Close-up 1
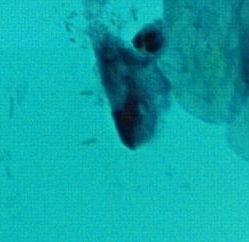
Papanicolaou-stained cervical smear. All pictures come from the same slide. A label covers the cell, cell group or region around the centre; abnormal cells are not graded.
Screening result: not interpretable
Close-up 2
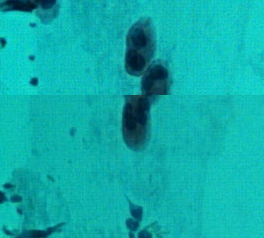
Screening result: not interpretable
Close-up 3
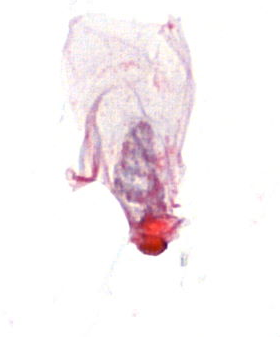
Screening result: abnormal epithelial cells
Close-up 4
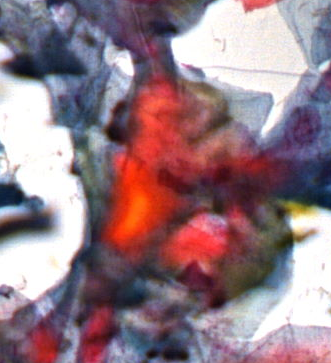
Screening result: not interpretable
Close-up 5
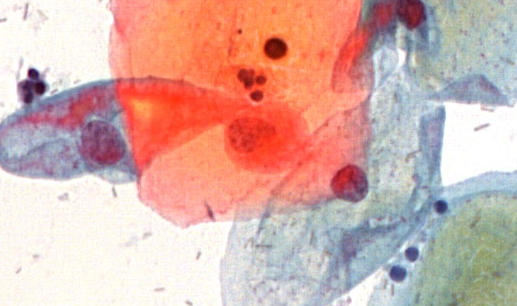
Screening result: normal, NILM
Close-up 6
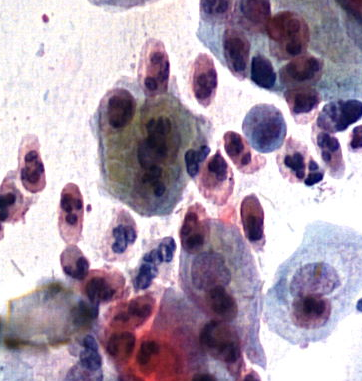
Screening result: abnormal epithelial cells
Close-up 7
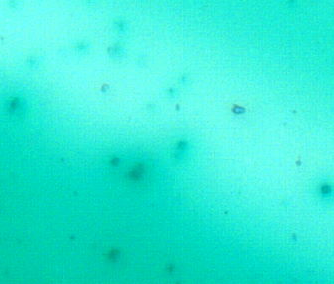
Screening result: not interpretable
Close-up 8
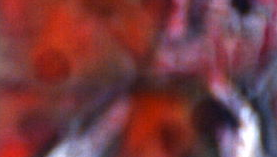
Screening result: not interpretable